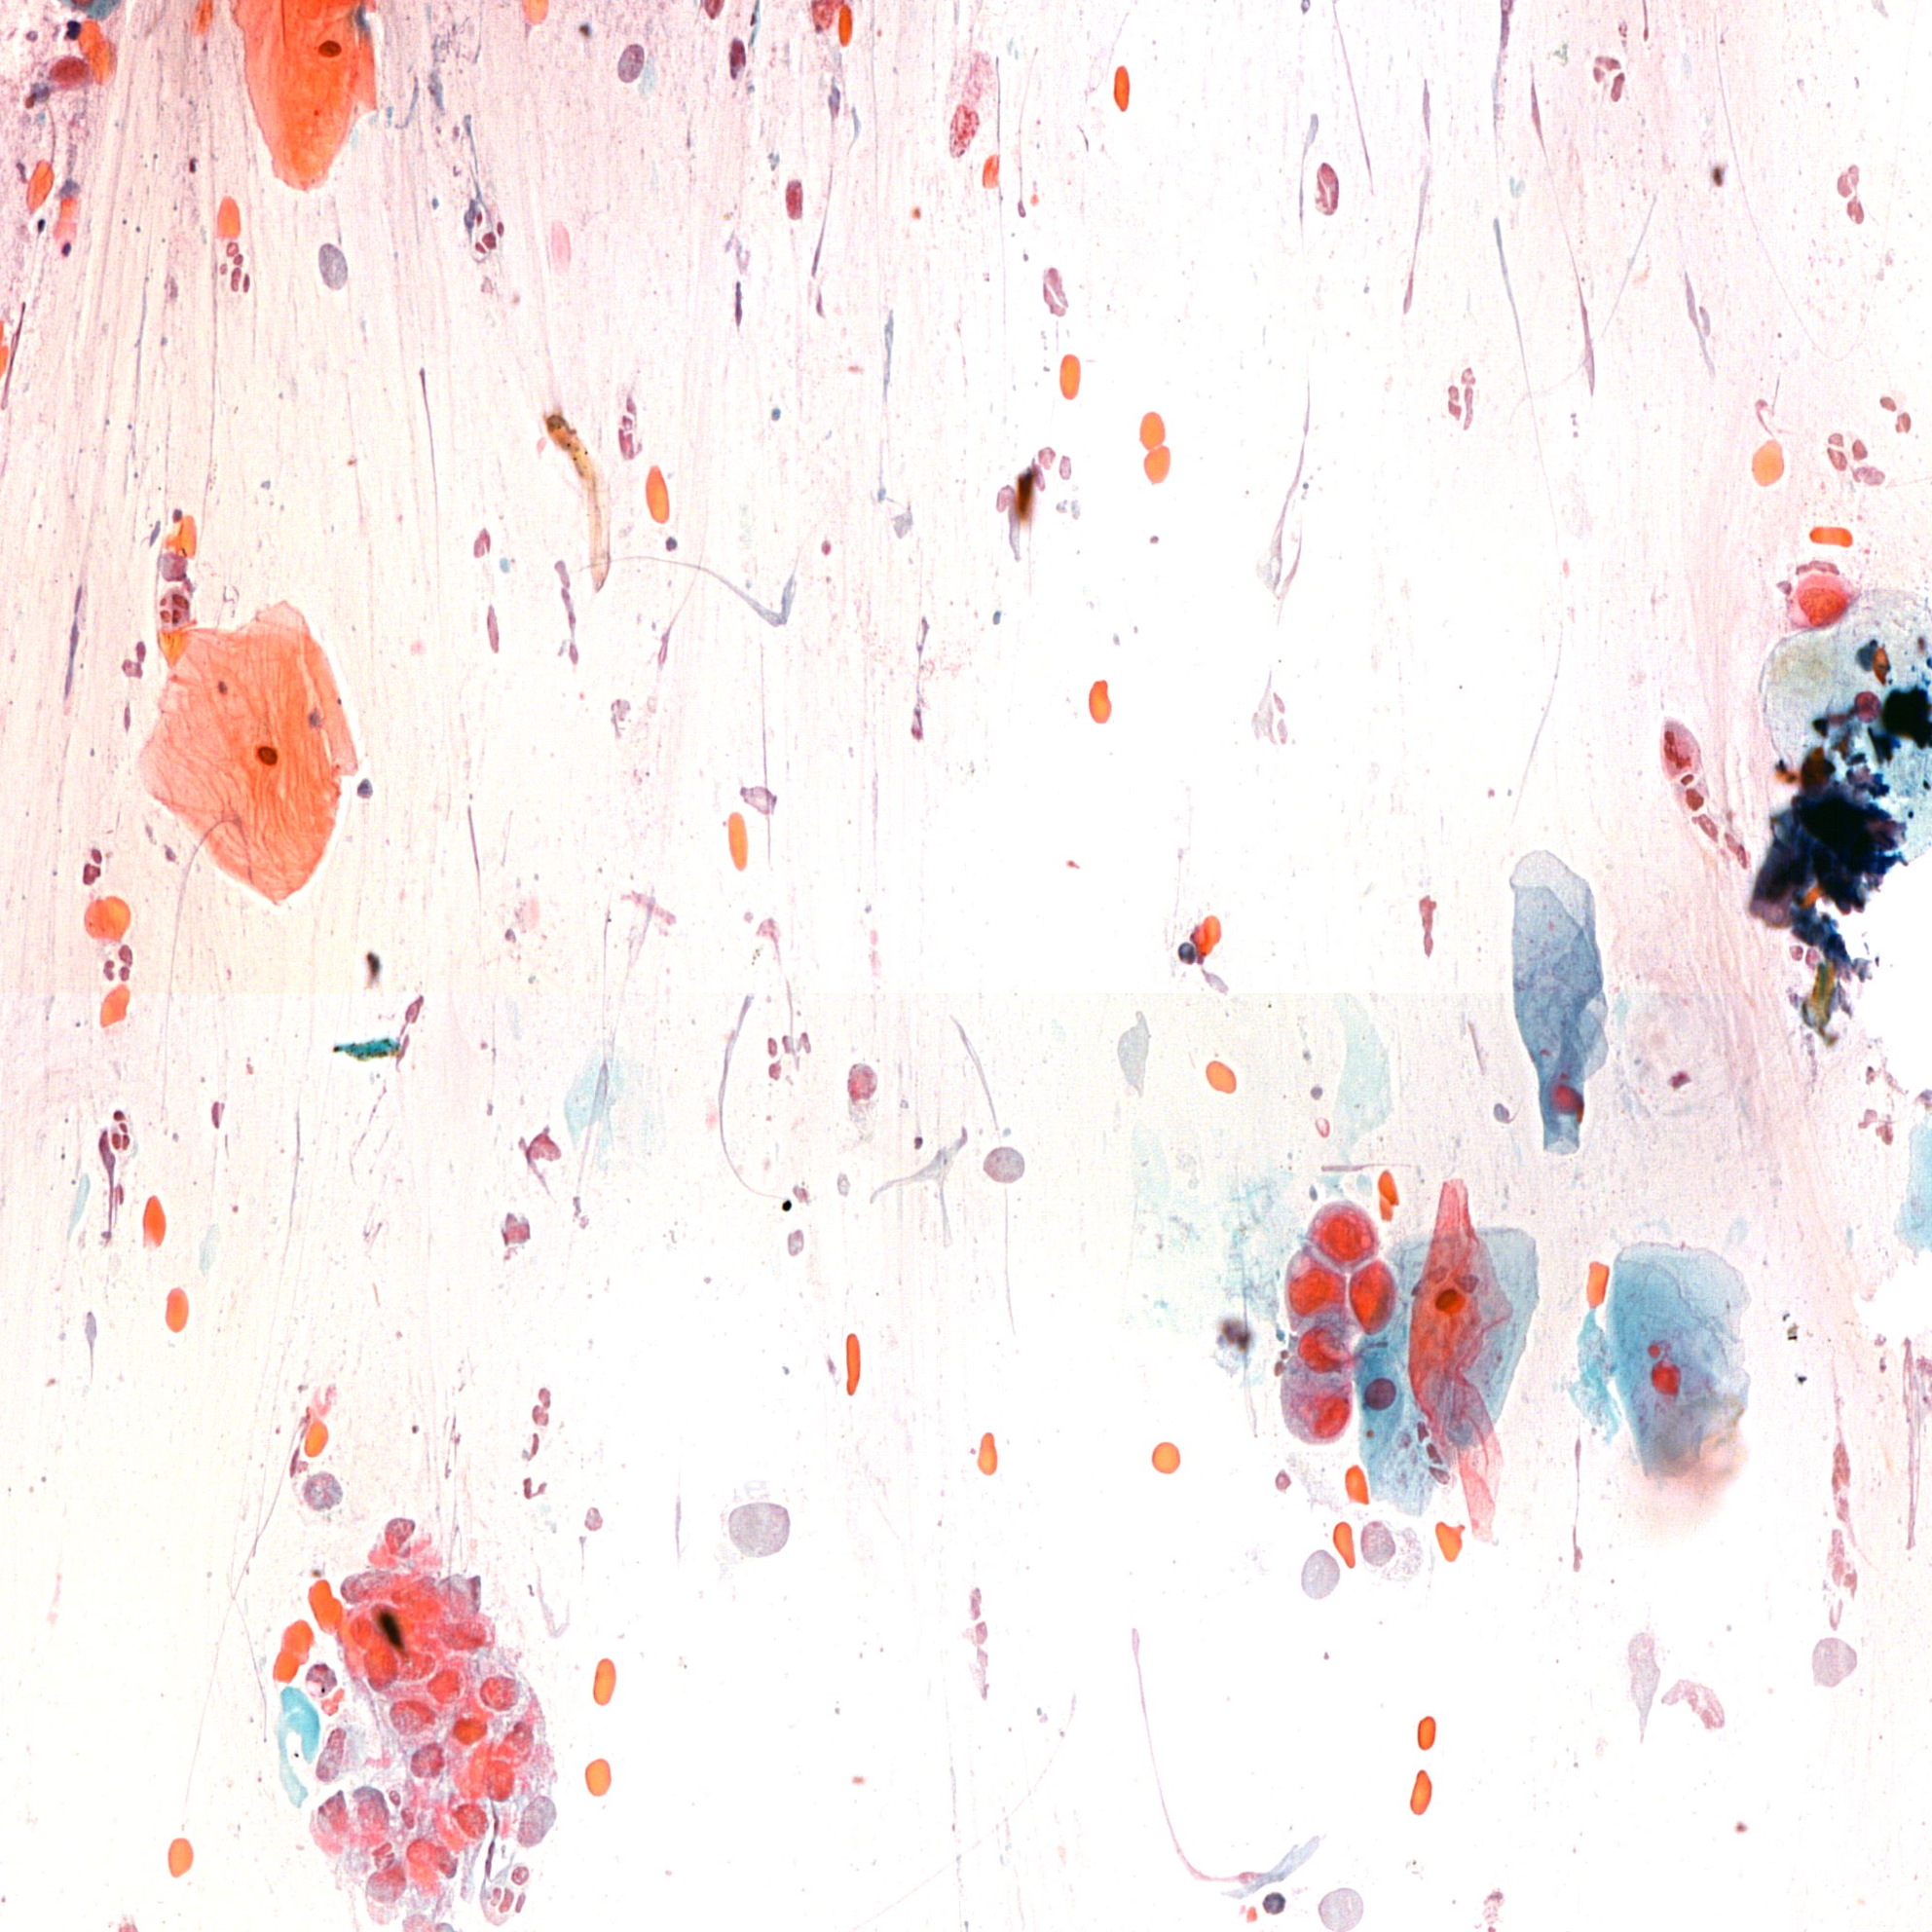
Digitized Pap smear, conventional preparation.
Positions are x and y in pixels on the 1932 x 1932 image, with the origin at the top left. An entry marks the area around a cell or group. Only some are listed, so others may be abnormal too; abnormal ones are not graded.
1. Normal cells (NILM): x=291, y=94
2. Normal cells (NILM): x=266, y=761
3. Normal cells (NILM): x=1554, y=991
4. Normal cells (NILM): x=1666, y=1369
5. Abnormal epithelial cells: x=1432, y=1446
6. Abnormal epithelial cells: x=433, y=1655